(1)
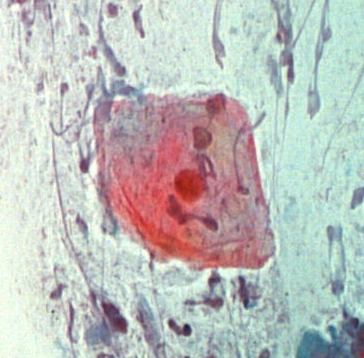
Conventional Pap smear, Papanicolaou stain, scanned with a 20x objective.
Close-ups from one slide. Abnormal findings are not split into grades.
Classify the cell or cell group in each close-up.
Interpretation: negative for intraepithelial lesion or malignancy (NILM).
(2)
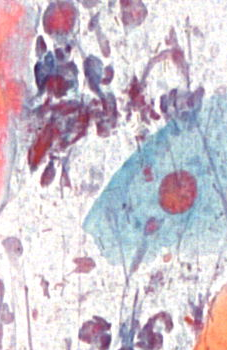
Read as negative for intraepithelial lesion or malignancy (NILM).
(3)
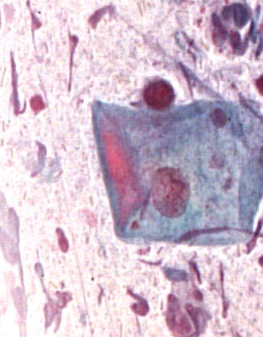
Seen here: negative for intraepithelial lesion or malignancy (NILM).
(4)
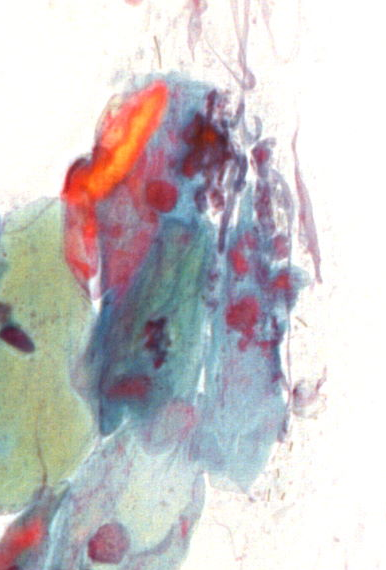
Interpretation: negative for intraepithelial lesion or malignancy (NILM).
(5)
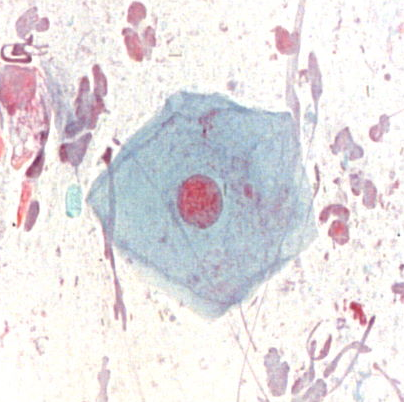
Read as negative for intraepithelial lesion or malignancy (NILM).